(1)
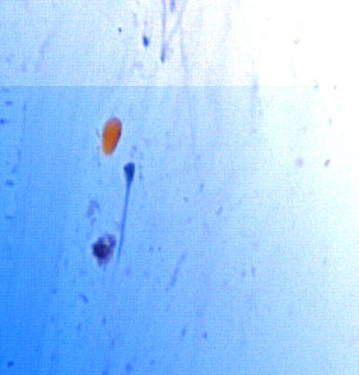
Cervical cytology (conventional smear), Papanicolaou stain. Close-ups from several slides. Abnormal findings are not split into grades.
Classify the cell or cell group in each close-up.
Not interpretable.
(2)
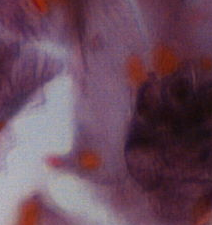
Classified as not interpretable.
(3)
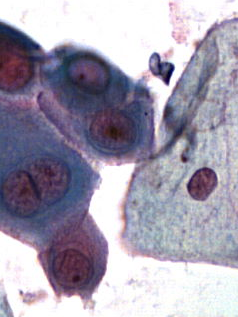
Read as abnormal cells (epithelial cell abnormality).
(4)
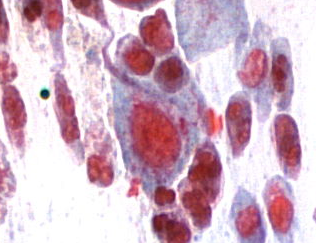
Classified as abnormal cells (epithelial cell abnormality).
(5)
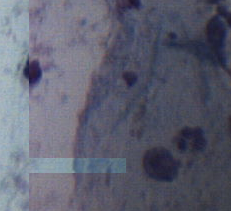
Negative for intraepithelial lesion or malignancy (NILM).
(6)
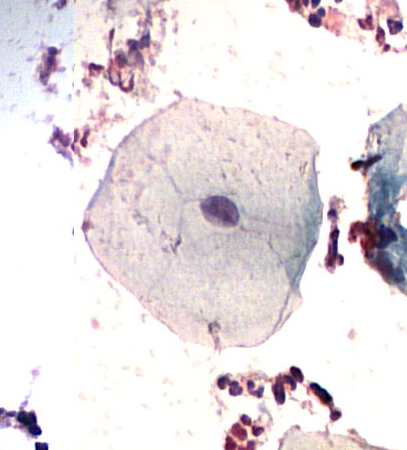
Seen here: negative for intraepithelial lesion or malignancy (NILM).